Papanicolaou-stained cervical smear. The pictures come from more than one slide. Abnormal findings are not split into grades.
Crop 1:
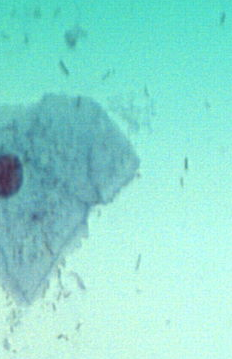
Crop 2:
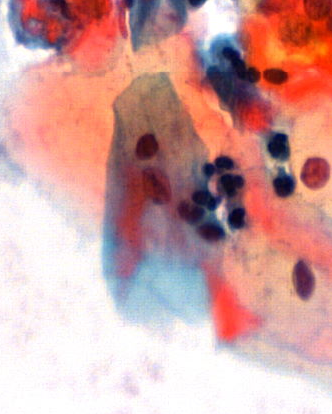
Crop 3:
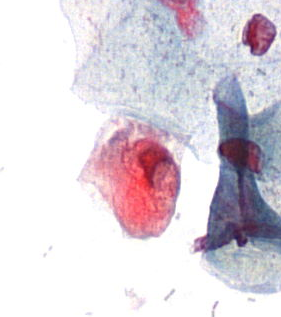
Crop 1: not interpretable
Crop 2: normal cells (NILM)
Crop 3: abnormal epithelial cells